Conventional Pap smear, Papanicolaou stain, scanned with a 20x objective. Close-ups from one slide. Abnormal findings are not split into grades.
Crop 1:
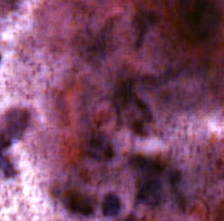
Unsuitable for assessment.
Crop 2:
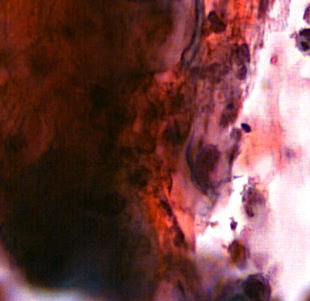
Unsuitable for assessment.
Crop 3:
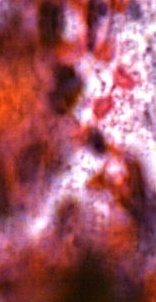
Unsuitable for assessment.
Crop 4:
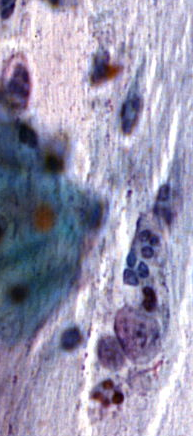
Unsuitable for assessment.